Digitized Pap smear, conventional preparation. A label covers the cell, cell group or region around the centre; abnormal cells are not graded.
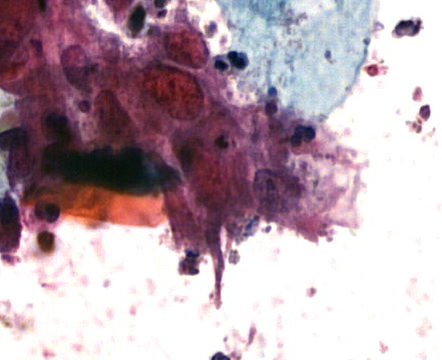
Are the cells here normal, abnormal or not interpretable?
Epithelial cell abnormality.